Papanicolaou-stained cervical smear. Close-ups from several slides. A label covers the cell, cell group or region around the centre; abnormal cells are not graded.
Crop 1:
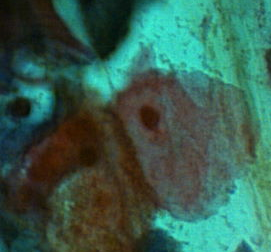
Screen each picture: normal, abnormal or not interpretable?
Seen here: no epithelial abnormality (NILM).
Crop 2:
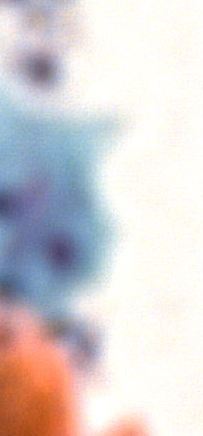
Classified as not interpretable.
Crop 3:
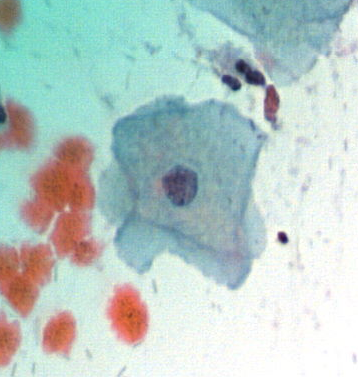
Seen here: no epithelial abnormality (NILM).
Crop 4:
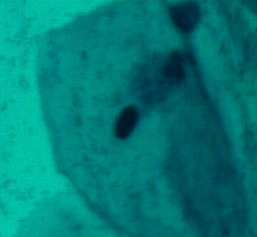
Classified as no epithelial abnormality (NILM).
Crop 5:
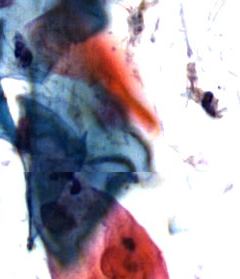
Interpretation: not interpretable.